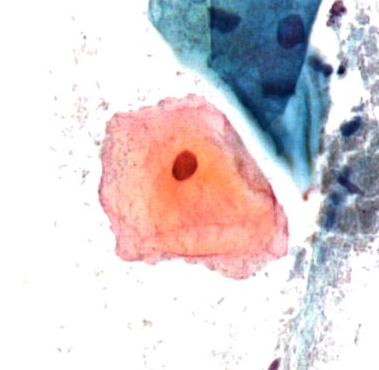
Cervical cytology (conventional smear), Papanicolaou stain.
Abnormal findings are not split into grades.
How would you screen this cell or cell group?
Negative for intraepithelial lesion or malignancy (NILM).